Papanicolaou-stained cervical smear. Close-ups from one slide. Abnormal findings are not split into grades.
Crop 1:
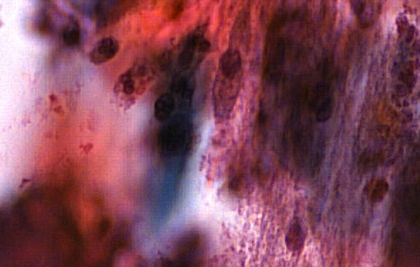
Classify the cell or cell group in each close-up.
Seen here: unsuitable for assessment.
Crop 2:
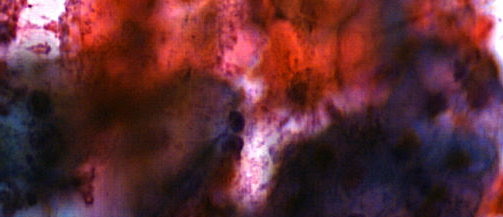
Classified as unsuitable for assessment.
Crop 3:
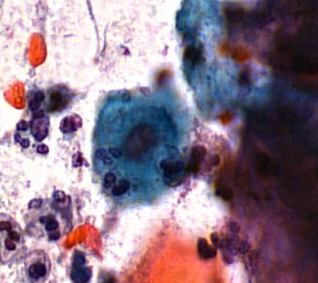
Read as unsuitable for assessment.